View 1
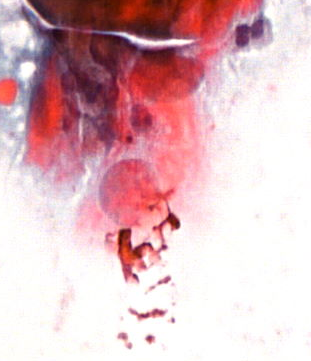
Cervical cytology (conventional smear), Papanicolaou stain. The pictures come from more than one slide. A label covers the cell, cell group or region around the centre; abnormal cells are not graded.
Seen here: not interpretable.
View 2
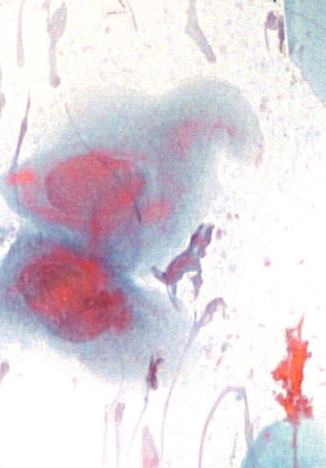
Classified as abnormal cells (epithelial cell abnormality).